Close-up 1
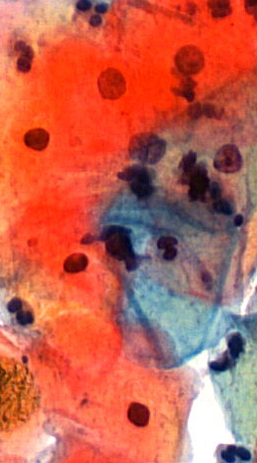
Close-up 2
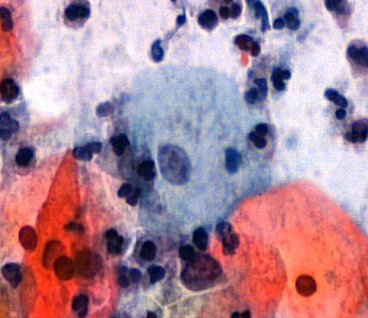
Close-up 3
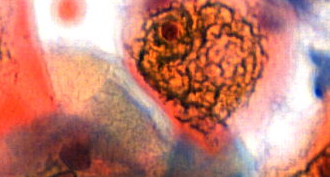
Papanicolaou-stained cervical smear.
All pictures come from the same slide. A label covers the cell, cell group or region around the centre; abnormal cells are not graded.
Close-up 1: no epithelial abnormality (NILM)
Close-up 2: no epithelial abnormality (NILM)
Close-up 3: not suitable for evaluation